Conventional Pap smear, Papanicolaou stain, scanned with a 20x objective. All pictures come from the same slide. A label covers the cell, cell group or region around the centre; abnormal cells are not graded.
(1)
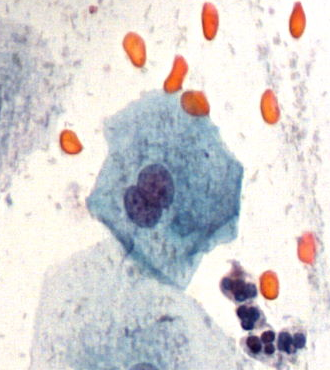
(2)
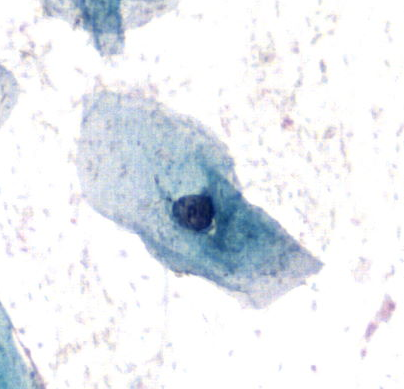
{"image_1": "normal cells (NILM)", "image_2": "abnormal cells (epithelial cell abnormality)"}